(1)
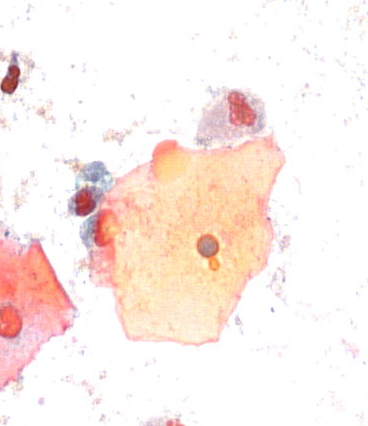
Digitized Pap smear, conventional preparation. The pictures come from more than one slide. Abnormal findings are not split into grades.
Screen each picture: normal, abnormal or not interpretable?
Classified as no epithelial abnormality (NILM).
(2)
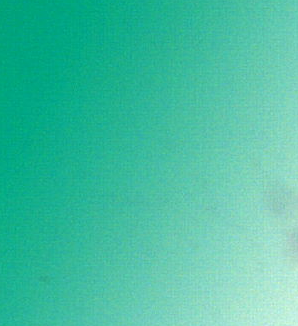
Not suitable for evaluation.
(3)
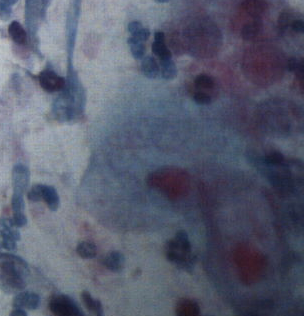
Interpretation: no epithelial abnormality (NILM).
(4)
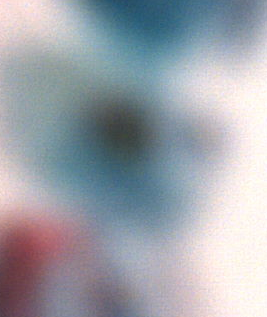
Seen here: not suitable for evaluation.
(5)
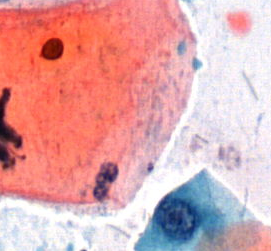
Classified as no epithelial abnormality (NILM).
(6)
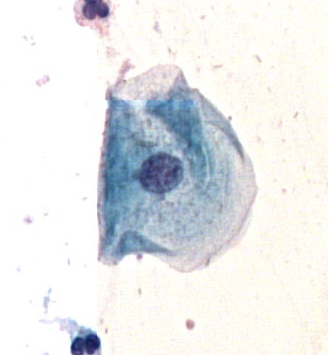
Seen here: no epithelial abnormality (NILM).